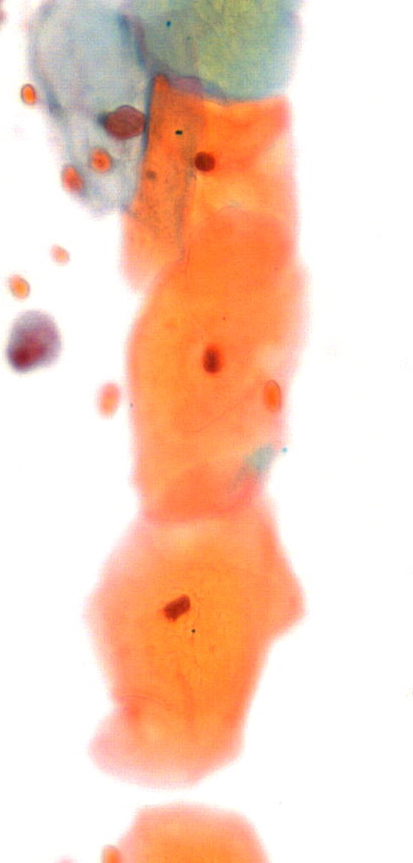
Papanicolaou-stained cervical smear.
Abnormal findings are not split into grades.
Normal, NILM.